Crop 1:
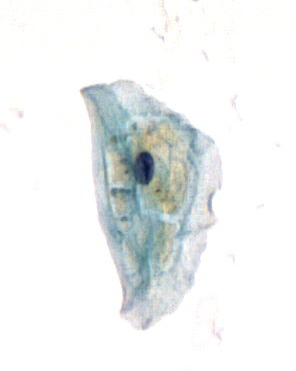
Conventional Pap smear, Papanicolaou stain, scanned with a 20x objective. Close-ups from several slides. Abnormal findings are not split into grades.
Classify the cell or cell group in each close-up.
Read as no epithelial abnormality (NILM).
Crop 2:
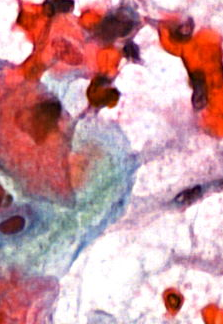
Classified as not interpretable.